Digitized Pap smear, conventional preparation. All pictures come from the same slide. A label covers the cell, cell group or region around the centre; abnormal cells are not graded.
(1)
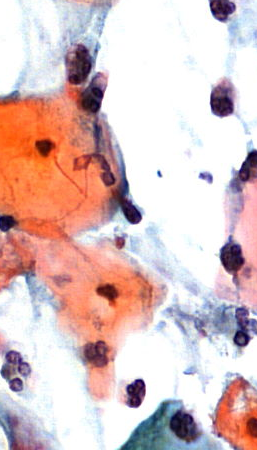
{"screening_result": "normal cells (NILM)"}
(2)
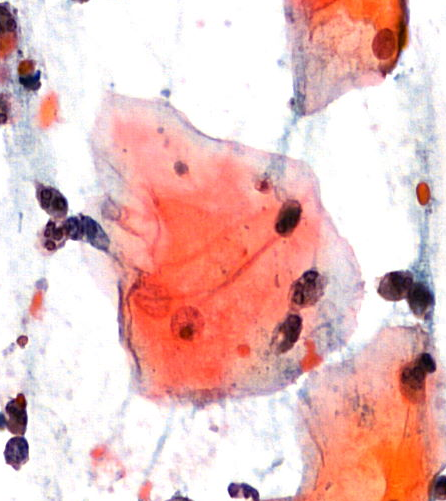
{"screening_result": "normal cells (NILM)"}
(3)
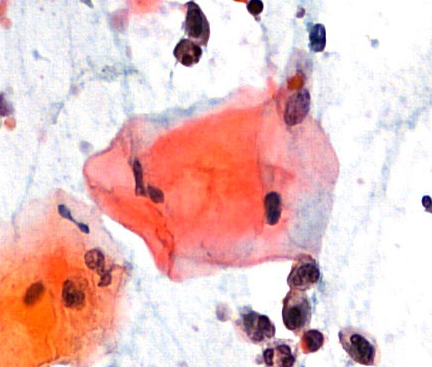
{"screening_result": "normal cells (NILM)"}